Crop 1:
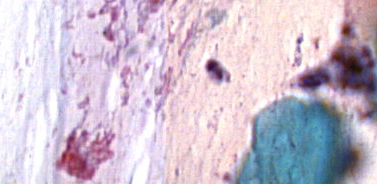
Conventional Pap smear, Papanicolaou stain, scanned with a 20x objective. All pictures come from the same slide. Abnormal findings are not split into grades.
Seen here: not suitable for evaluation.
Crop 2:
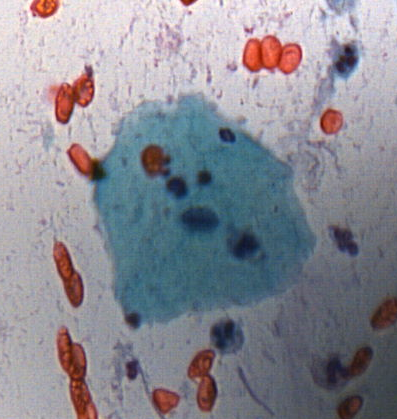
Interpretation: not suitable for evaluation.
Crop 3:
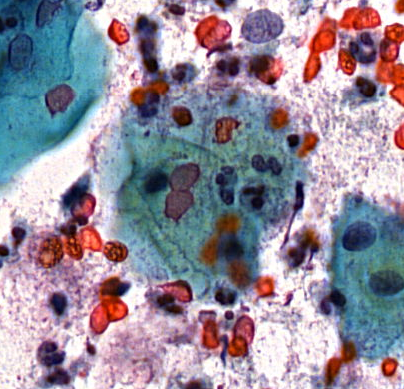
Read as no epithelial abnormality (NILM).
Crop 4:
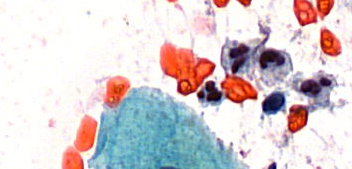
Seen here: not suitable for evaluation.
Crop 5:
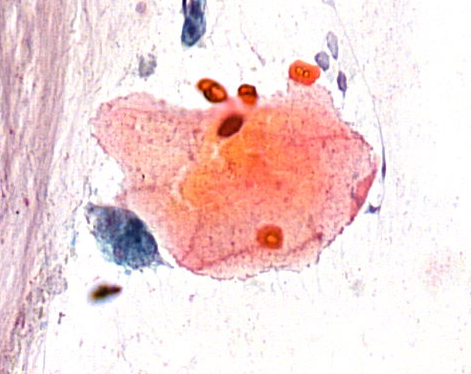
Seen here: no epithelial abnormality (NILM).